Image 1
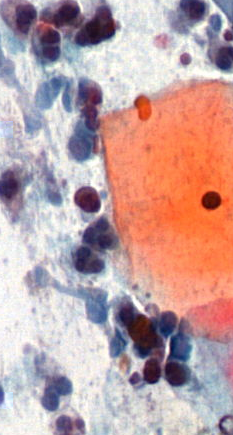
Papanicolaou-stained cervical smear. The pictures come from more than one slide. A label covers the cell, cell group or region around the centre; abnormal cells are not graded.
Seen here: not interpretable.
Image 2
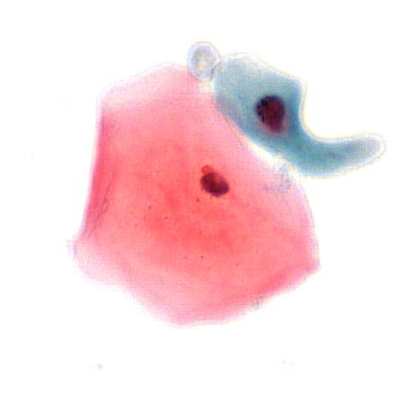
Classified as normal, NILM.
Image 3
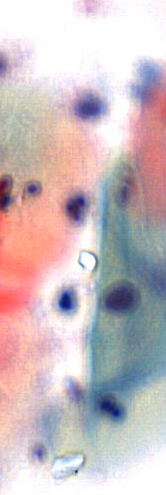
Classified as not interpretable.
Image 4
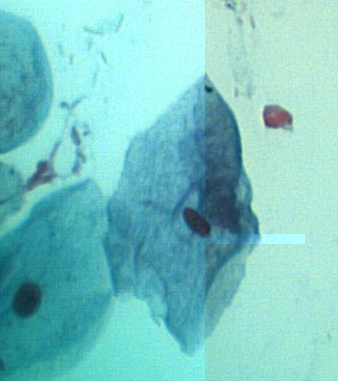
Classified as normal, NILM.
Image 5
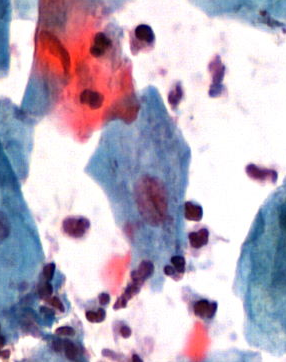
Classified as normal, NILM.